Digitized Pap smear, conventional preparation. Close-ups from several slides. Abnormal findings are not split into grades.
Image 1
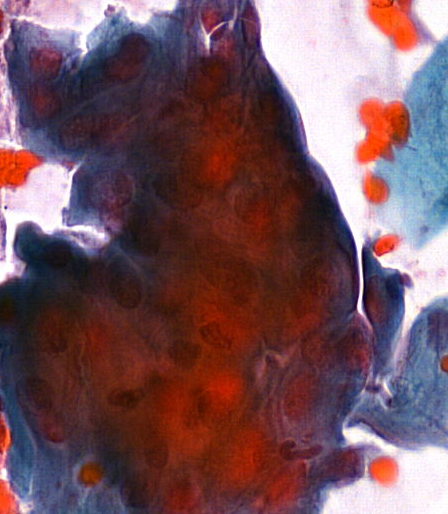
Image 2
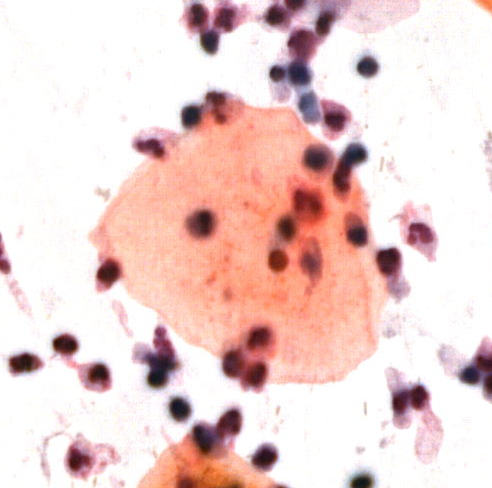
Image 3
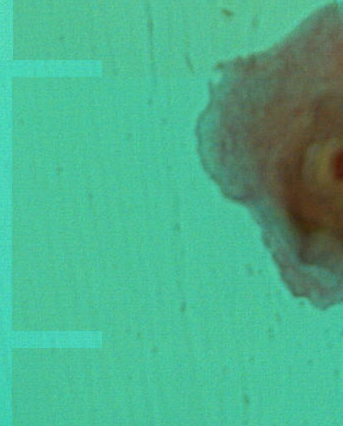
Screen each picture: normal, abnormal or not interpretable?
Image 1: abnormal epithelial cells
Image 2: negative for intraepithelial lesion or malignancy (NILM)
Image 3: not suitable for evaluation